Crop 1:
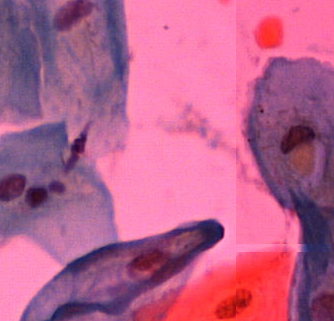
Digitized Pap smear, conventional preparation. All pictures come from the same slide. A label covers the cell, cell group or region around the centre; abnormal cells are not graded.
{"screening_result": "normal cells (NILM)"}
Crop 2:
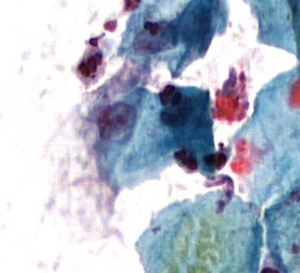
{"screening_result": "abnormal cells (epithelial cell abnormality)"}
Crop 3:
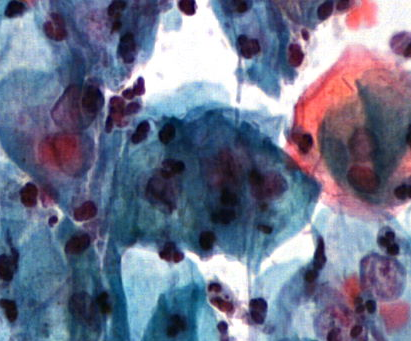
{"screening_result": "abnormal cells (epithelial cell abnormality)"}
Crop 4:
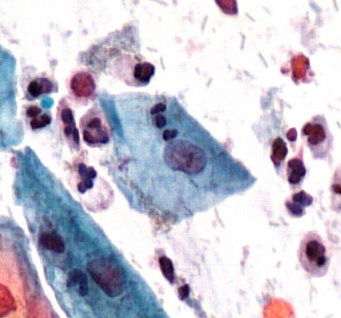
{"screening_result": "normal cells (NILM)"}